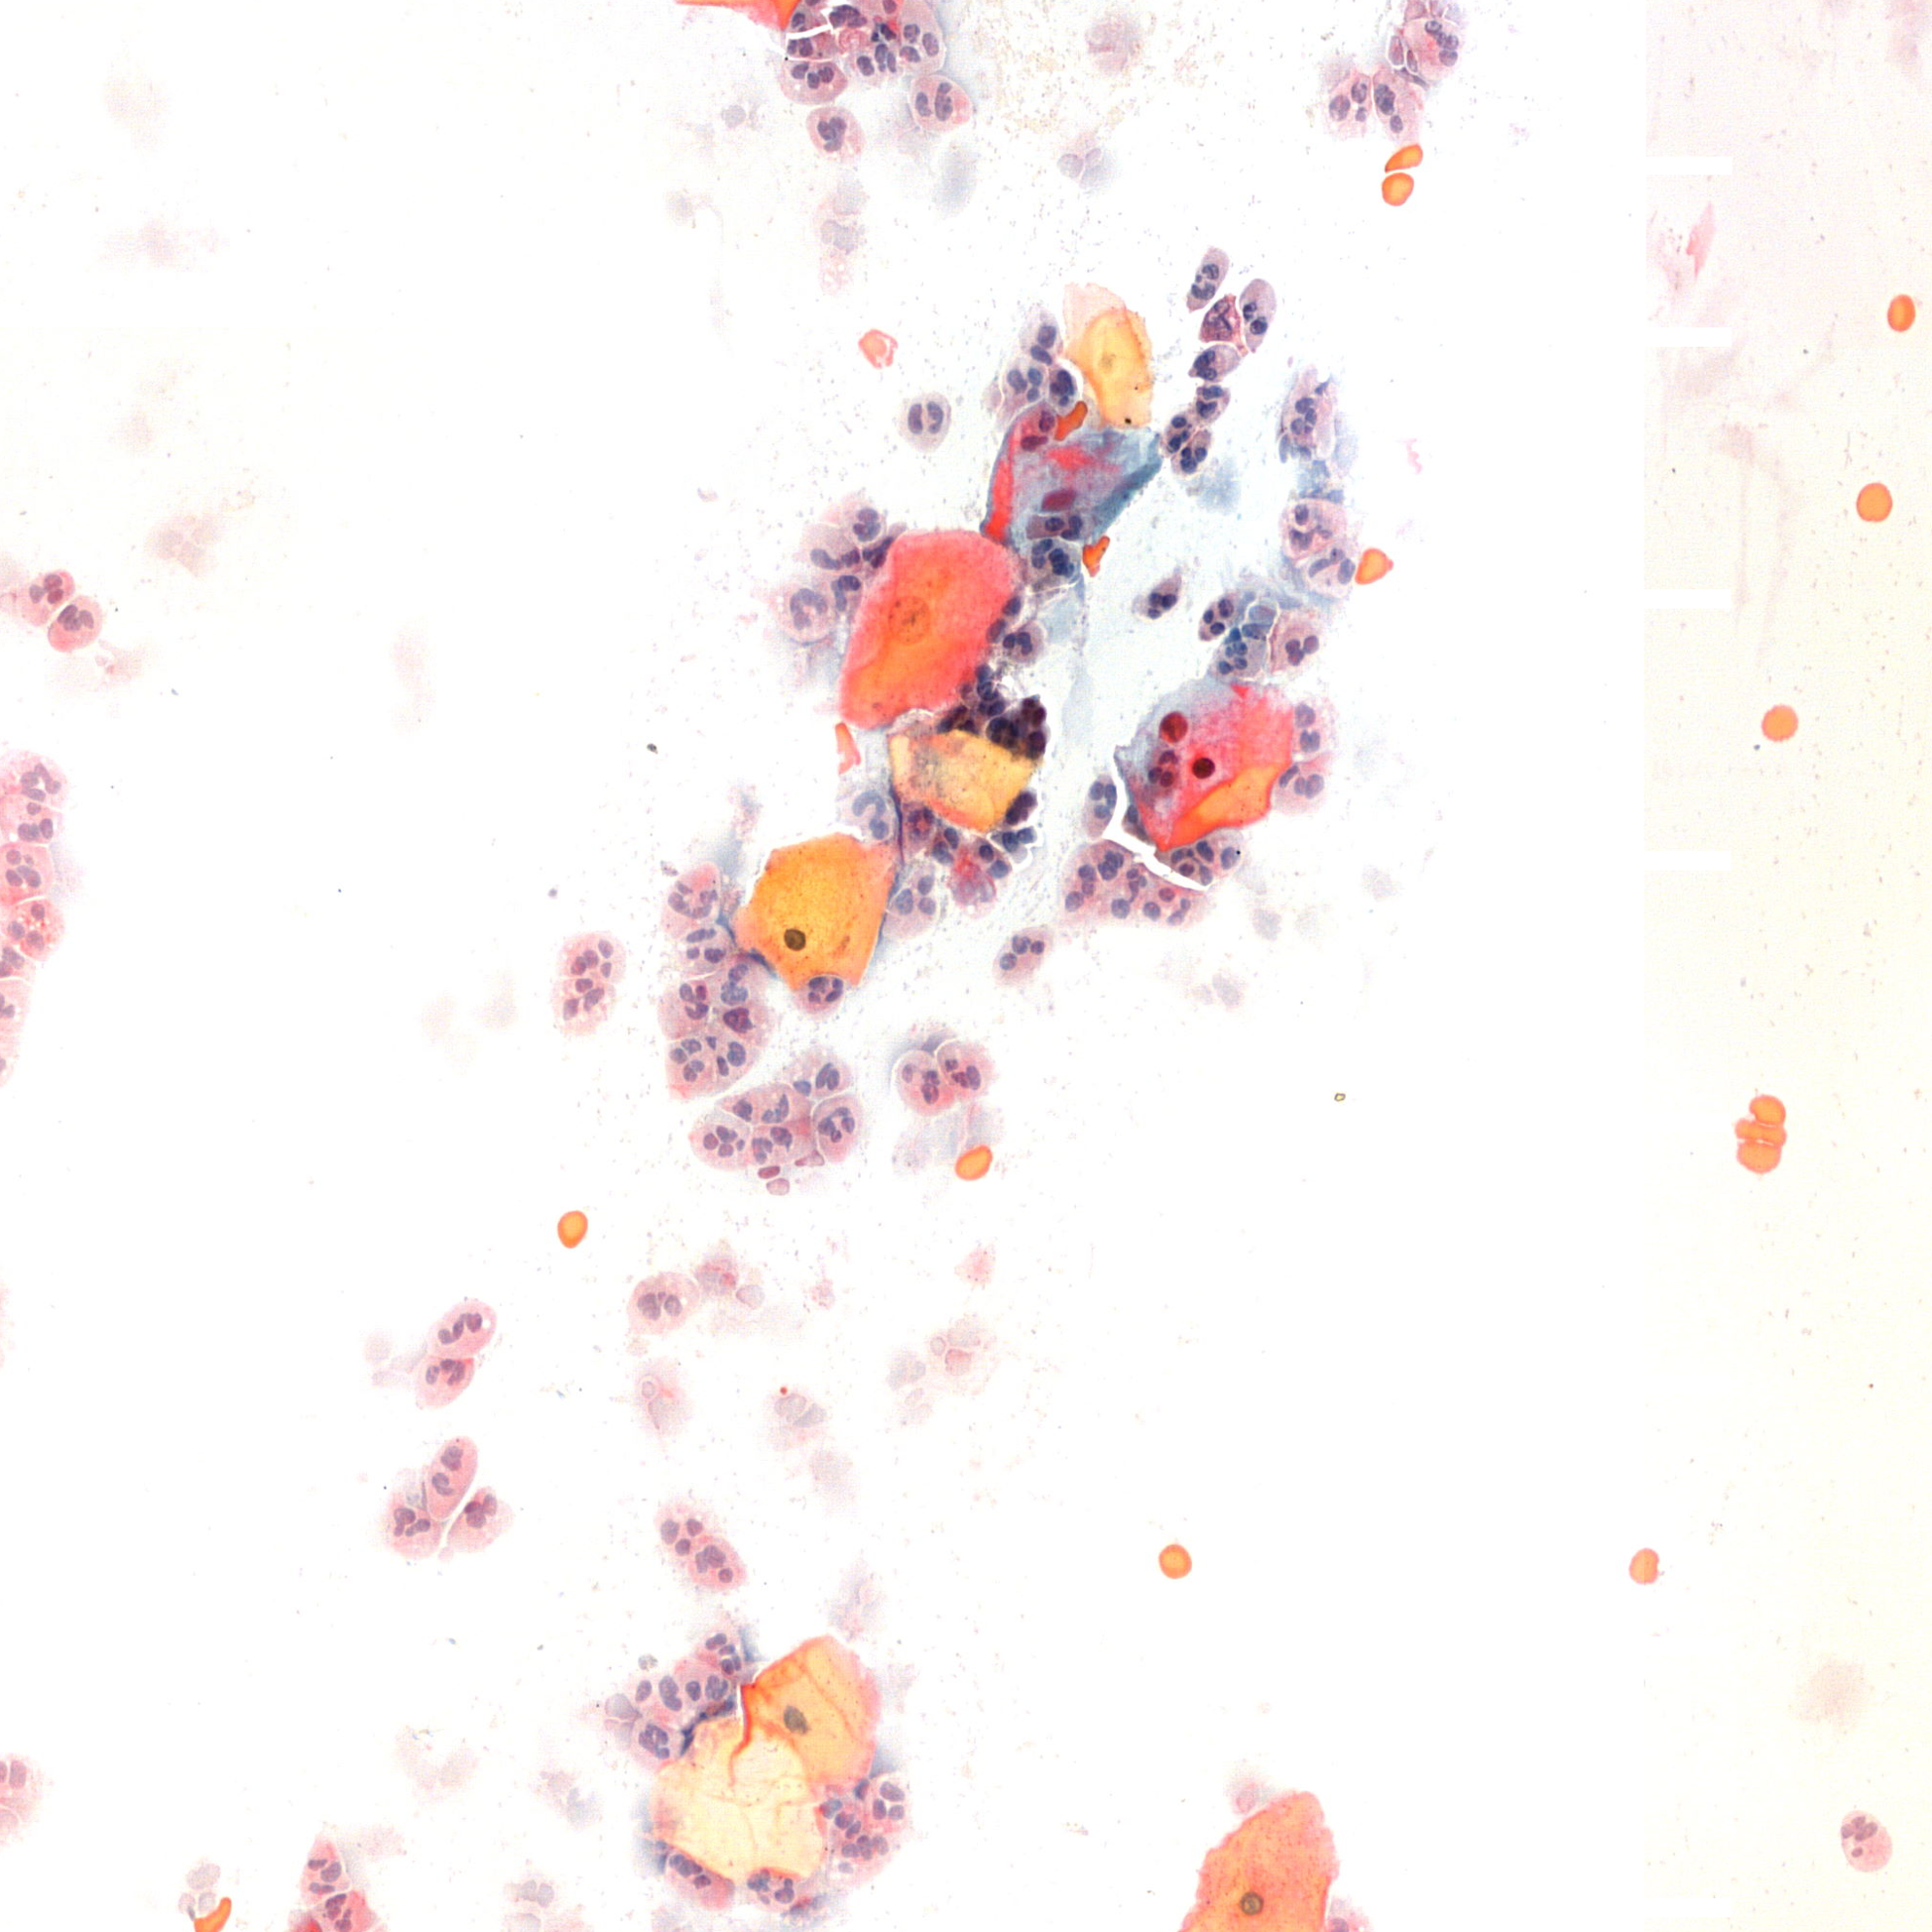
Digitized Pap smear, conventional preparation.
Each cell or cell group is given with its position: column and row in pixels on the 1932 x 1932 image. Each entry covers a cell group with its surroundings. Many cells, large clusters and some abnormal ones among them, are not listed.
1. Normal, NILM: column 1211, row 761
2. Normal, NILM: column 835, row 924
3. Normal, NILM: column 1268, row 1857